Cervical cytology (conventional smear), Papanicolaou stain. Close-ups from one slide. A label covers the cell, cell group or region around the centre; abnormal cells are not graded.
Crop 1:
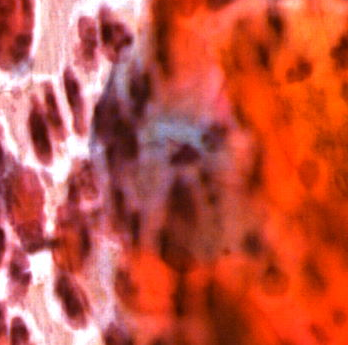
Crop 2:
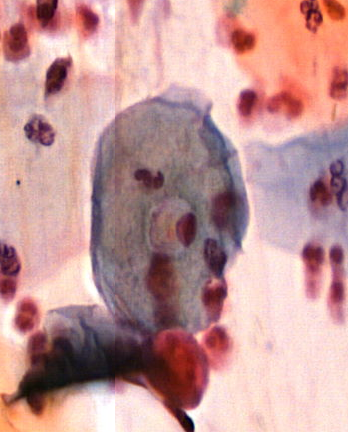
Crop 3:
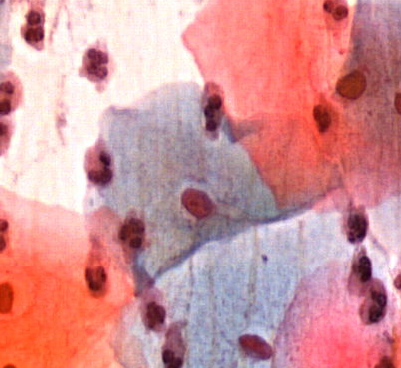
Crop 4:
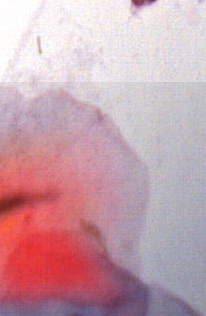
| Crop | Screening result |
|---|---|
| 1 | unsuitable for assessment |
| 2 | negative for intraepithelial lesion or malignancy (NILM) |
| 3 | negative for intraepithelial lesion or malignancy (NILM) |
| 4 | unsuitable for assessment |